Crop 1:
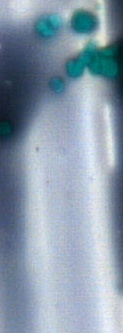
Cervical cytology (conventional smear), Papanicolaou stain.
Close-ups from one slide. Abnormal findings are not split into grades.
Screening result: unsuitable for assessment
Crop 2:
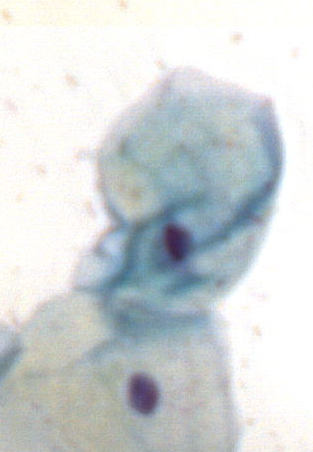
Screening result: unsuitable for assessment
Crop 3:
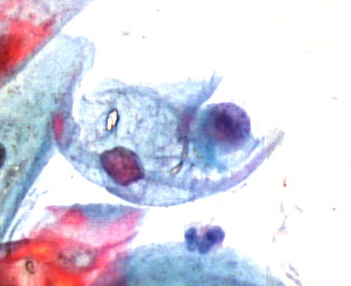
Screening result: unsuitable for assessment
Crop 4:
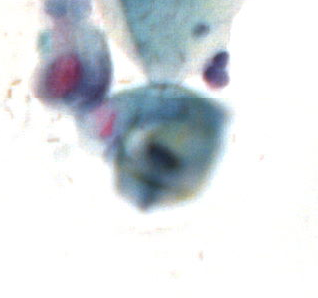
Screening result: unsuitable for assessment